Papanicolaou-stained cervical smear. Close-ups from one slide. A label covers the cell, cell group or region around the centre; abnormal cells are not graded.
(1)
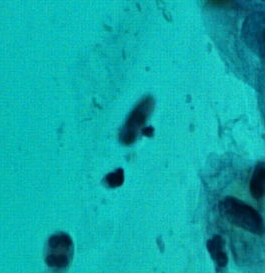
Classified as unsuitable for assessment.
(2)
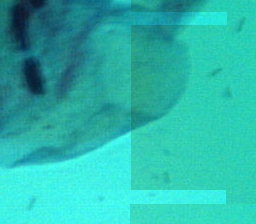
Interpretation: unsuitable for assessment.
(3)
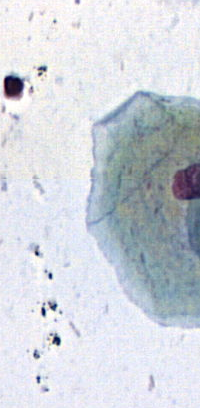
Unsuitable for assessment.